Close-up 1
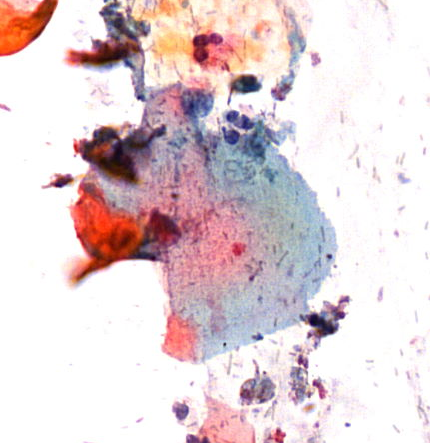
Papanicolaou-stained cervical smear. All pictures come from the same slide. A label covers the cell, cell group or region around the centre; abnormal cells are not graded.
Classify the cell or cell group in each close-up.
Not interpretable.
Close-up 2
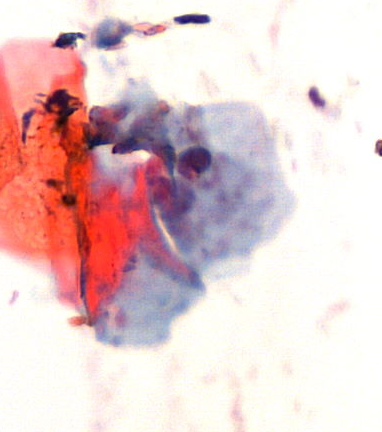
Read as not interpretable.
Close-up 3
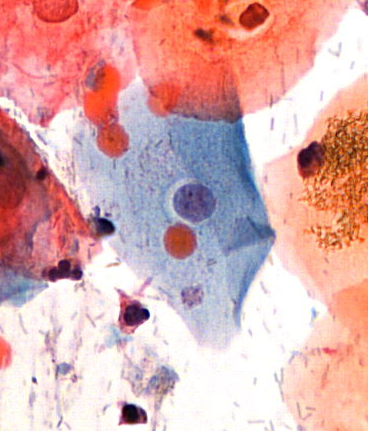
Interpretation: no epithelial abnormality (NILM).
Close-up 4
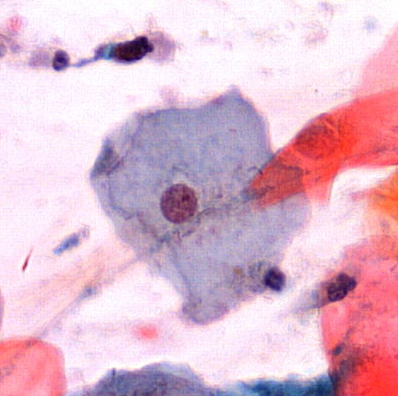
Seen here: no epithelial abnormality (NILM).
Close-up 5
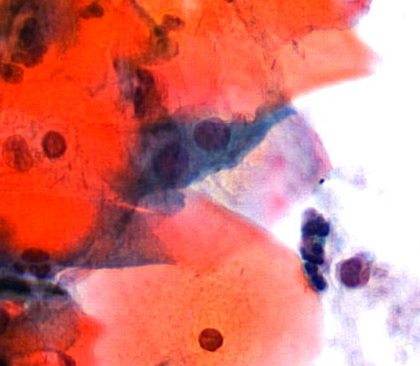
Read as no epithelial abnormality (NILM).
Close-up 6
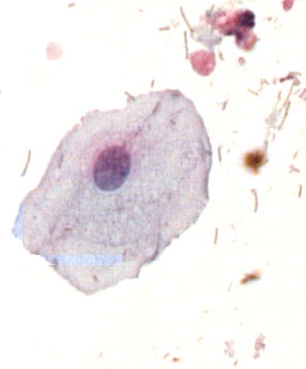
No epithelial abnormality (NILM).